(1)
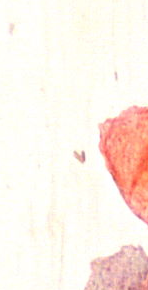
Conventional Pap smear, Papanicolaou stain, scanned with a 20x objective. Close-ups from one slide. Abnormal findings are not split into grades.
{"screening_result": "not interpretable"}
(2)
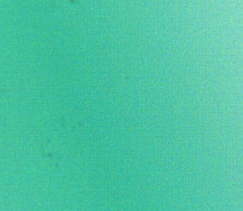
{"screening_result": "not interpretable"}
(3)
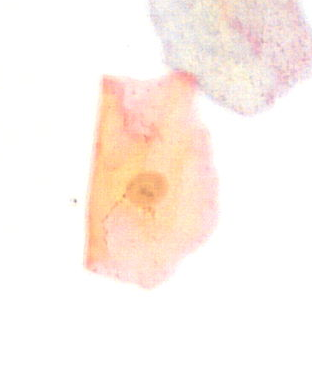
{"screening_result": "not interpretable"}
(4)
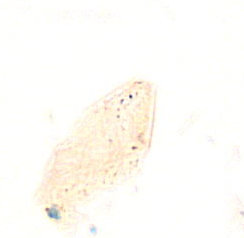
{"screening_result": "not interpretable"}